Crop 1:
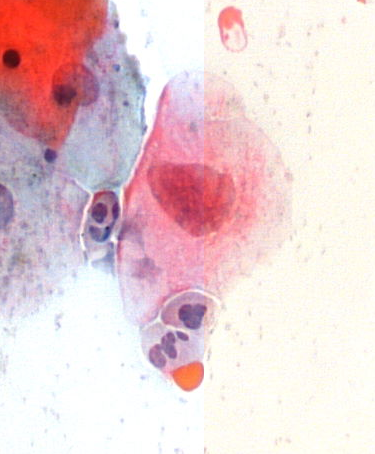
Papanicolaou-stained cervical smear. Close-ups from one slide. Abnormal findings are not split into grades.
Seen here: abnormal cells (epithelial cell abnormality).
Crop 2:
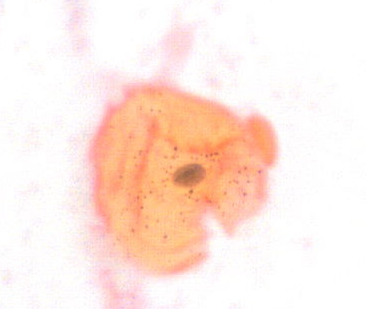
No epithelial abnormality (NILM).
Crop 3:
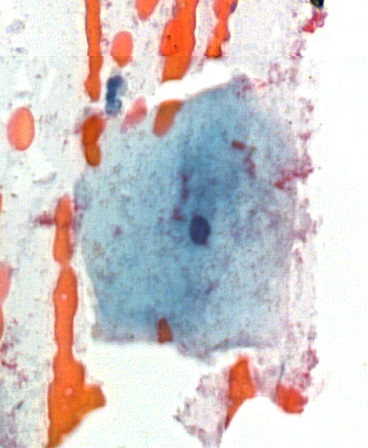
Classified as no epithelial abnormality (NILM).
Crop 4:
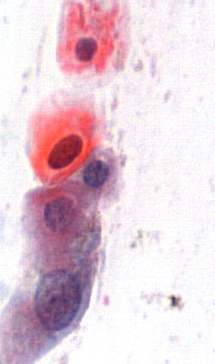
Classified as abnormal cells (epithelial cell abnormality).
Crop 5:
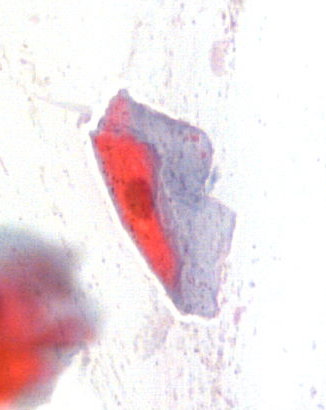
Read as no epithelial abnormality (NILM).
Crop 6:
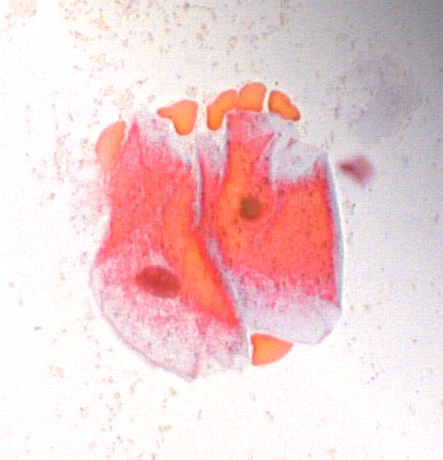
Seen here: no epithelial abnormality (NILM).
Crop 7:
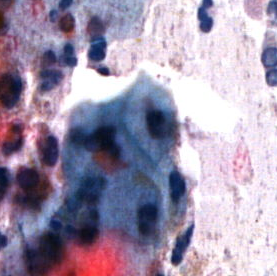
Classified as no epithelial abnormality (NILM).
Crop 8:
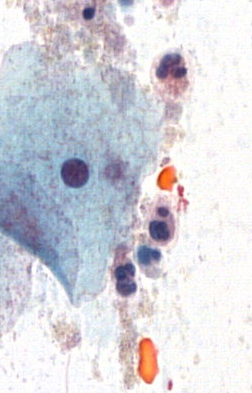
Interpretation: no epithelial abnormality (NILM).